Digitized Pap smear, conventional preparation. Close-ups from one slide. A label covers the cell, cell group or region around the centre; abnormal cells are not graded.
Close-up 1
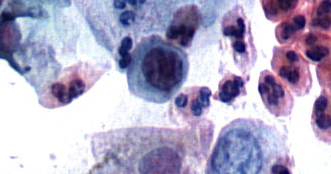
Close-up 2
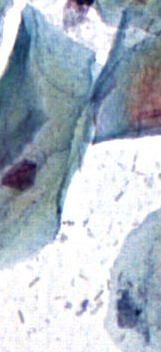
Close-up 1: abnormal epithelial cells
Close-up 2: not interpretable